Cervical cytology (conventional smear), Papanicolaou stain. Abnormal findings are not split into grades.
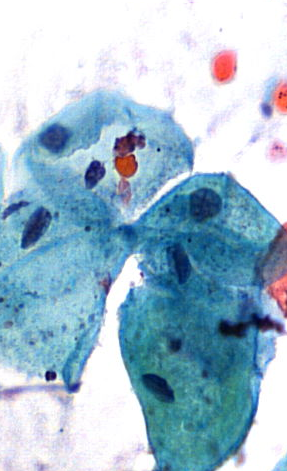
Read as no epithelial abnormality (NILM).